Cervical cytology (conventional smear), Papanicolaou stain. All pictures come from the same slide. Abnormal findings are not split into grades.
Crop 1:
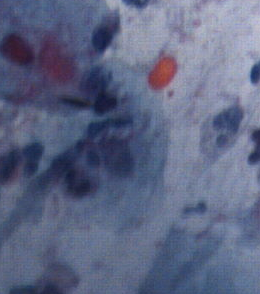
Not suitable for evaluation.
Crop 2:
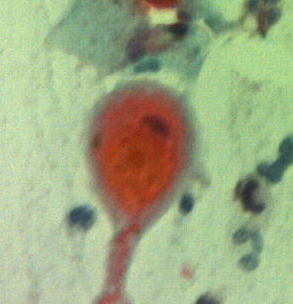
Read as not suitable for evaluation.
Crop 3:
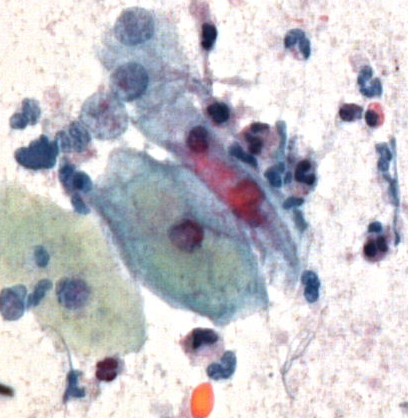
Classified as not suitable for evaluation.
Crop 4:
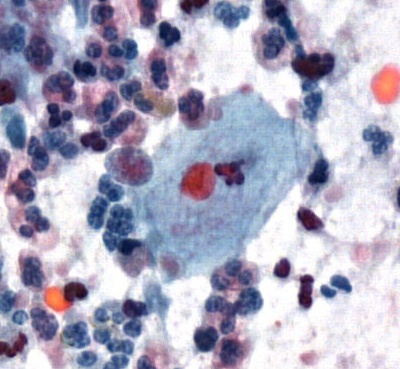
Read as not suitable for evaluation.
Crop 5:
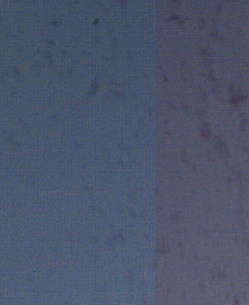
Seen here: not suitable for evaluation.
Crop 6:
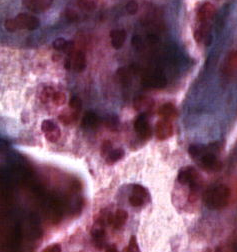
Interpretation: not suitable for evaluation.
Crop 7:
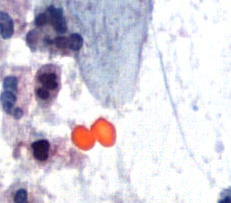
Not suitable for evaluation.
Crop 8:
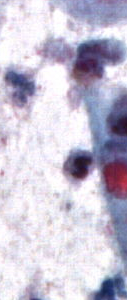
Read as not suitable for evaluation.